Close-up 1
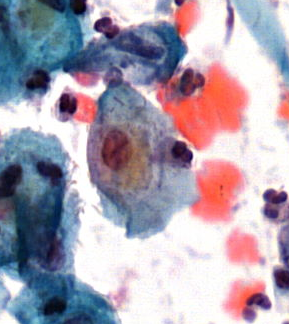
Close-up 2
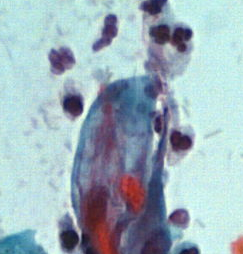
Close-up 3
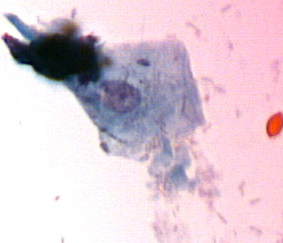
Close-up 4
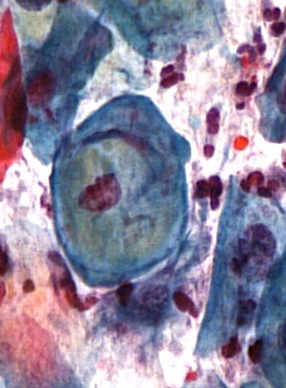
Conventional Pap smear, Papanicolaou stain, scanned with a 20x objective.
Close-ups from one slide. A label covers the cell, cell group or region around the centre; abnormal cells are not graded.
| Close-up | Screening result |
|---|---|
| 1 | normal, NILM |
| 2 | normal, NILM |
| 3 | normal, NILM |
| 4 | epithelial cell abnormality |